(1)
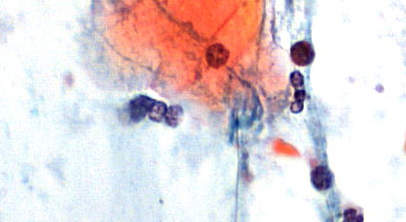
Conventional Pap smear, Papanicolaou stain, scanned with a 20x objective.
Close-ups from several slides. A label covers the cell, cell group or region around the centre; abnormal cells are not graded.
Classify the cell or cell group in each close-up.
Interpretation: normal cells (NILM).
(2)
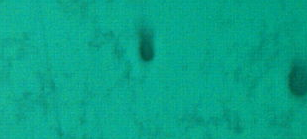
Not suitable for evaluation.
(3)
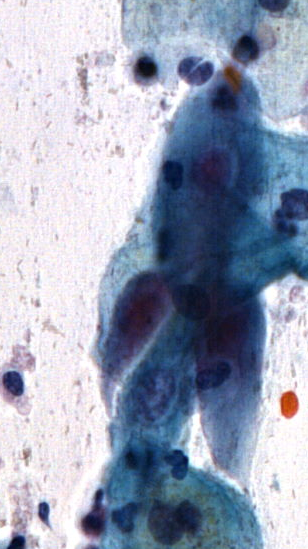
Interpretation: abnormal cells (epithelial cell abnormality).
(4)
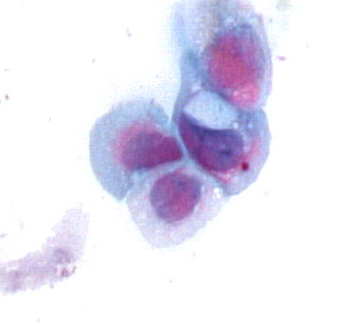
Seen here: abnormal cells (epithelial cell abnormality).
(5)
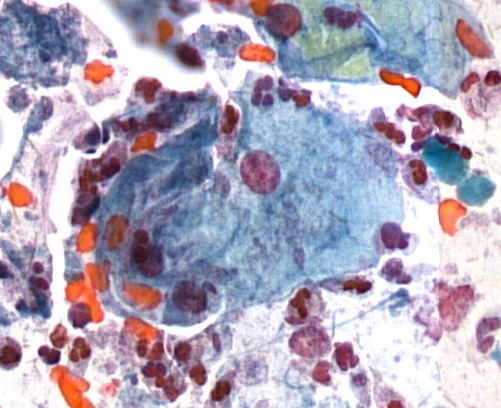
Interpretation: normal cells (NILM).